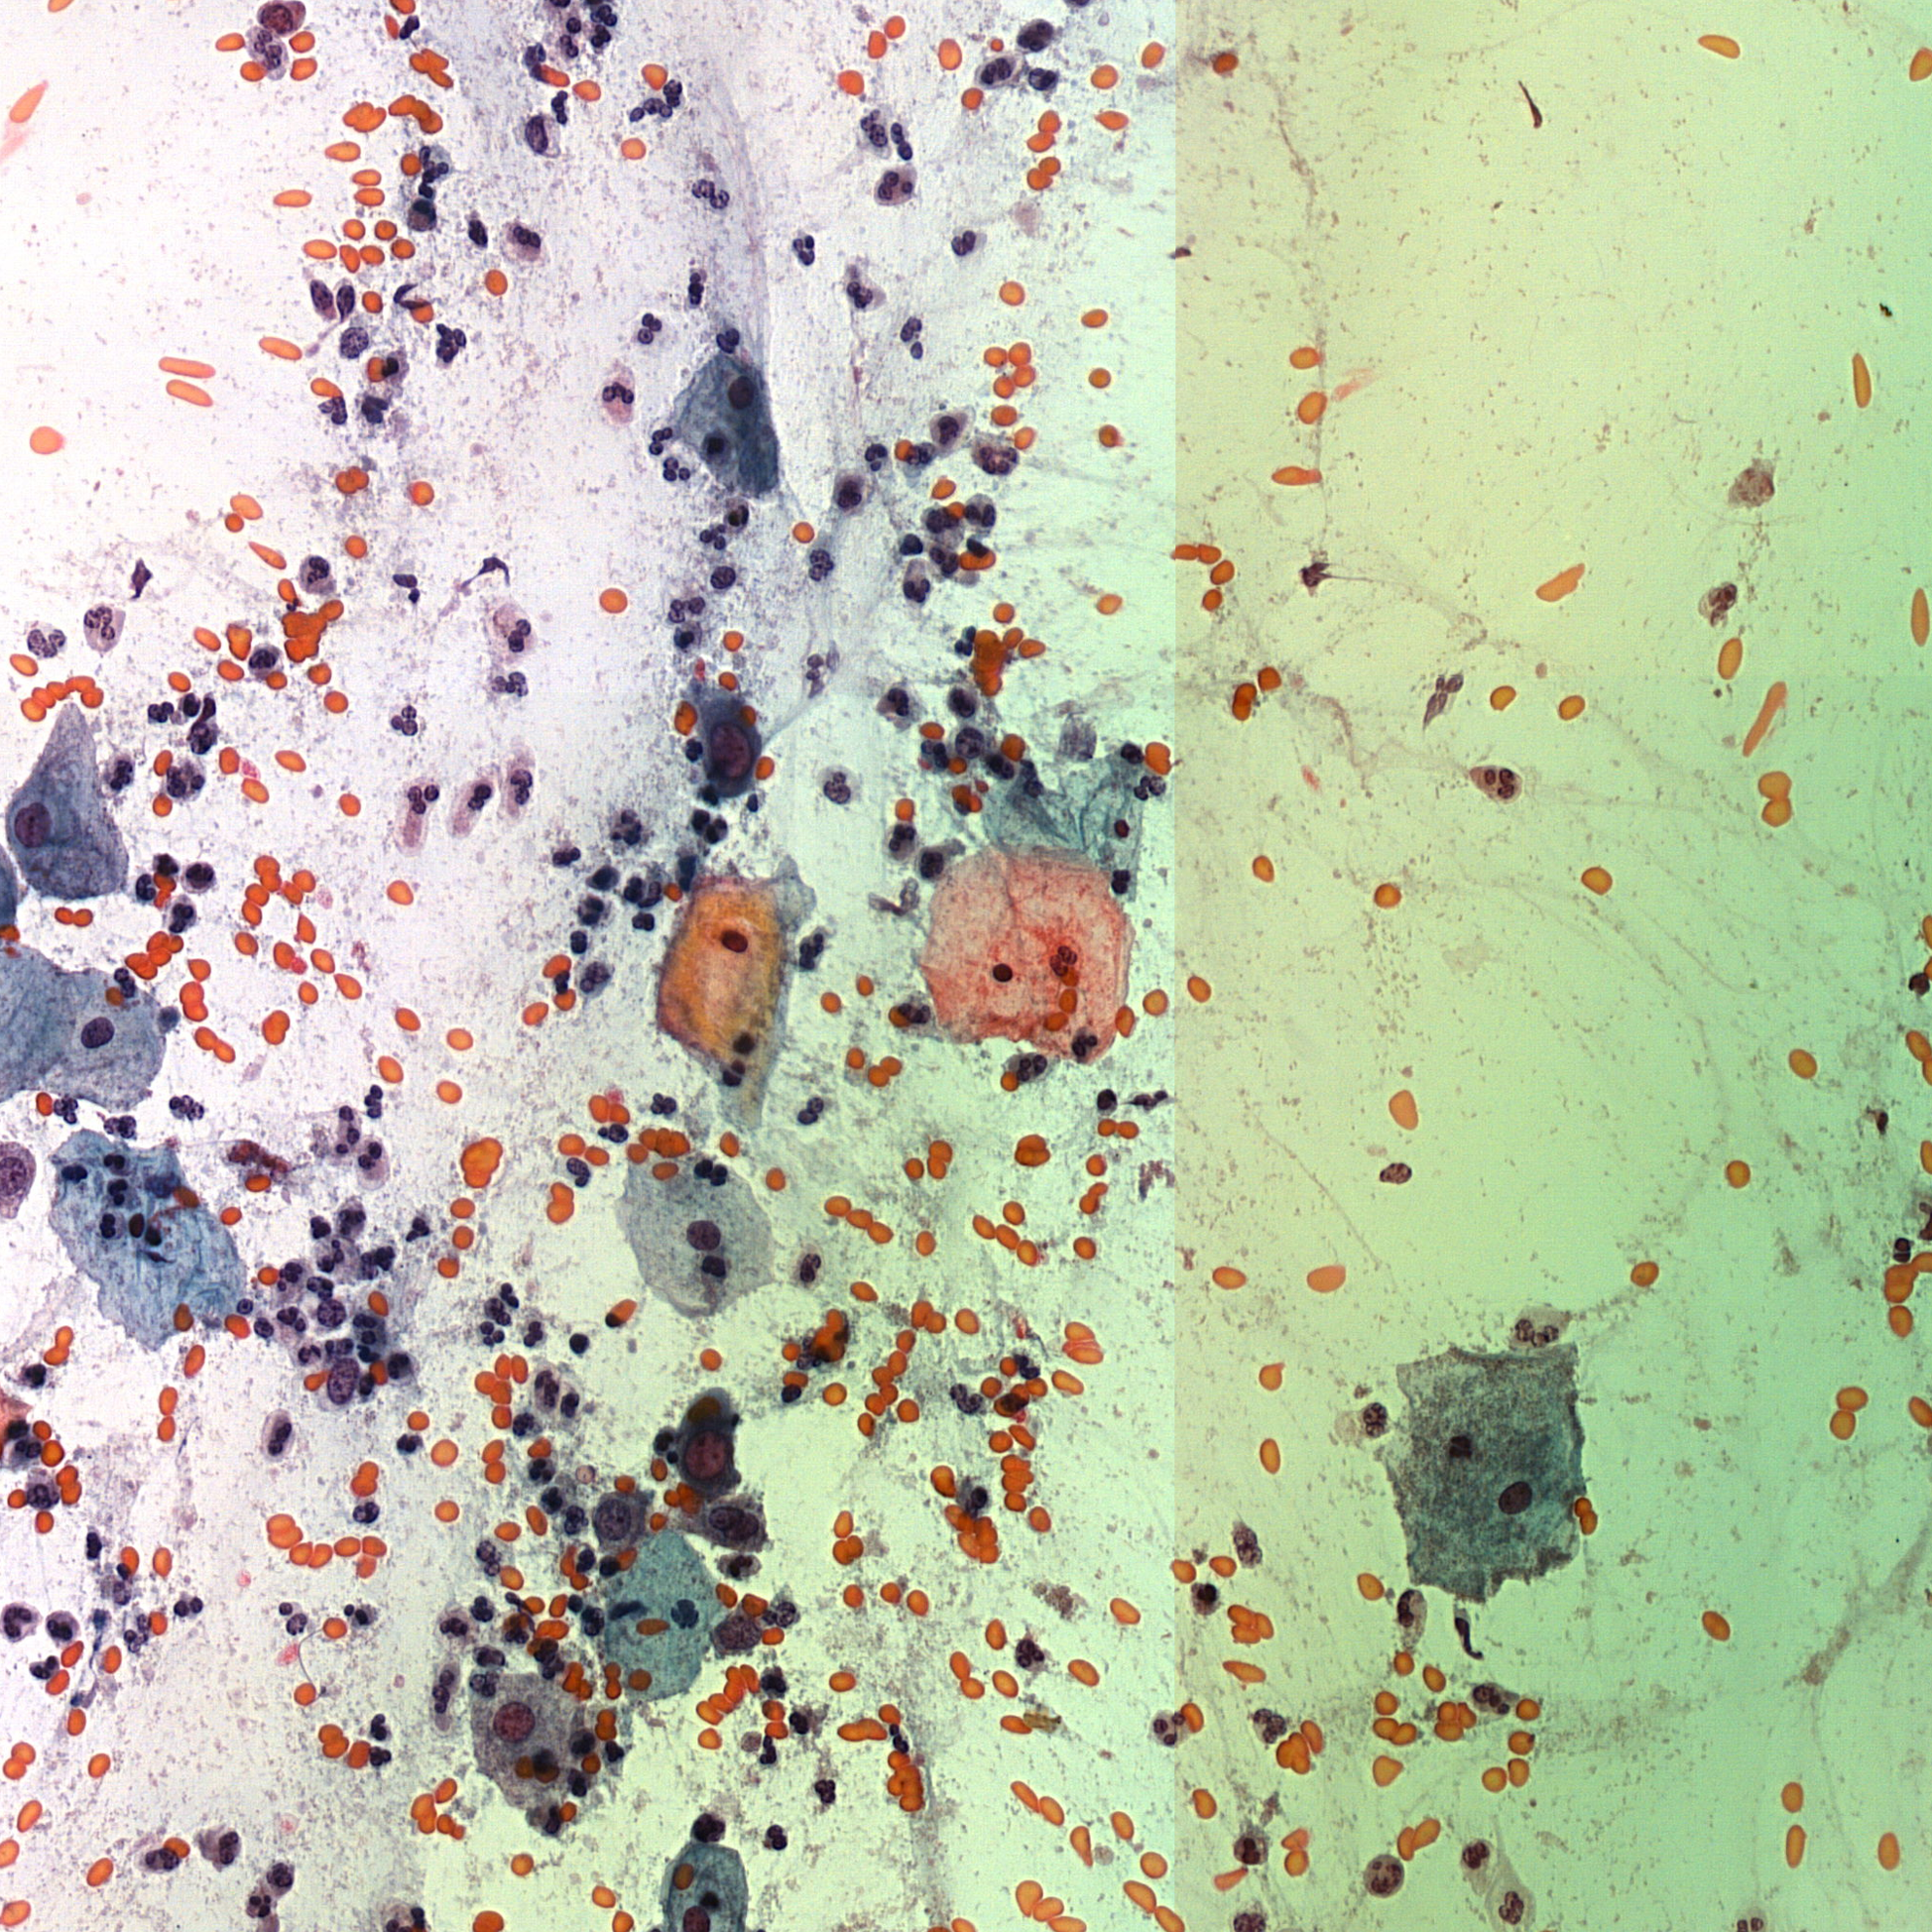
Cervical cytology (conventional smear), Papanicolaou stain.
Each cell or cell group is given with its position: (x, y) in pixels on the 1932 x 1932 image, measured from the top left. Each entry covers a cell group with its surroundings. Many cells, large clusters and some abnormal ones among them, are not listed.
No epithelial abnormality (NILM): (726, 433); (1026, 925); (720, 975); (170, 1240)